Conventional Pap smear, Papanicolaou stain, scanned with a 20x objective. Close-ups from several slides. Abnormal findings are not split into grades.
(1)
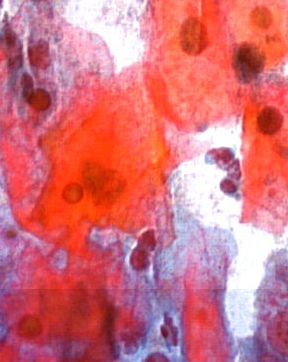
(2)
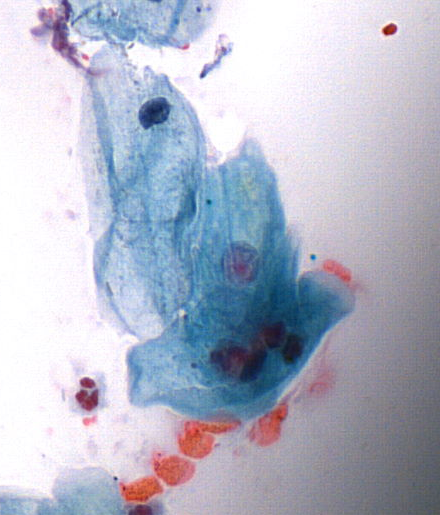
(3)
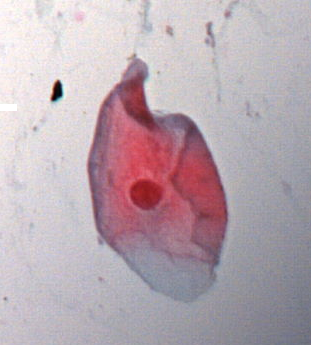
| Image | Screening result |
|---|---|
| 1 | negative for intraepithelial lesion or malignancy (NILM) |
| 2 | negative for intraepithelial lesion or malignancy (NILM) |
| 3 | negative for intraepithelial lesion or malignancy (NILM) |